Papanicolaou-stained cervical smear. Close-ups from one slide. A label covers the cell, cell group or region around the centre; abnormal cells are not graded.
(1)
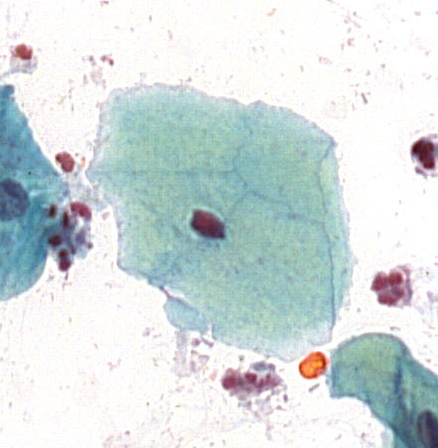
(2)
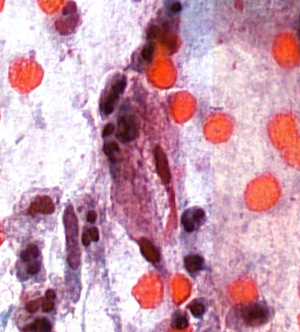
{"image_1": "normal cells (NILM)", "image_2": "normal cells (NILM)"}